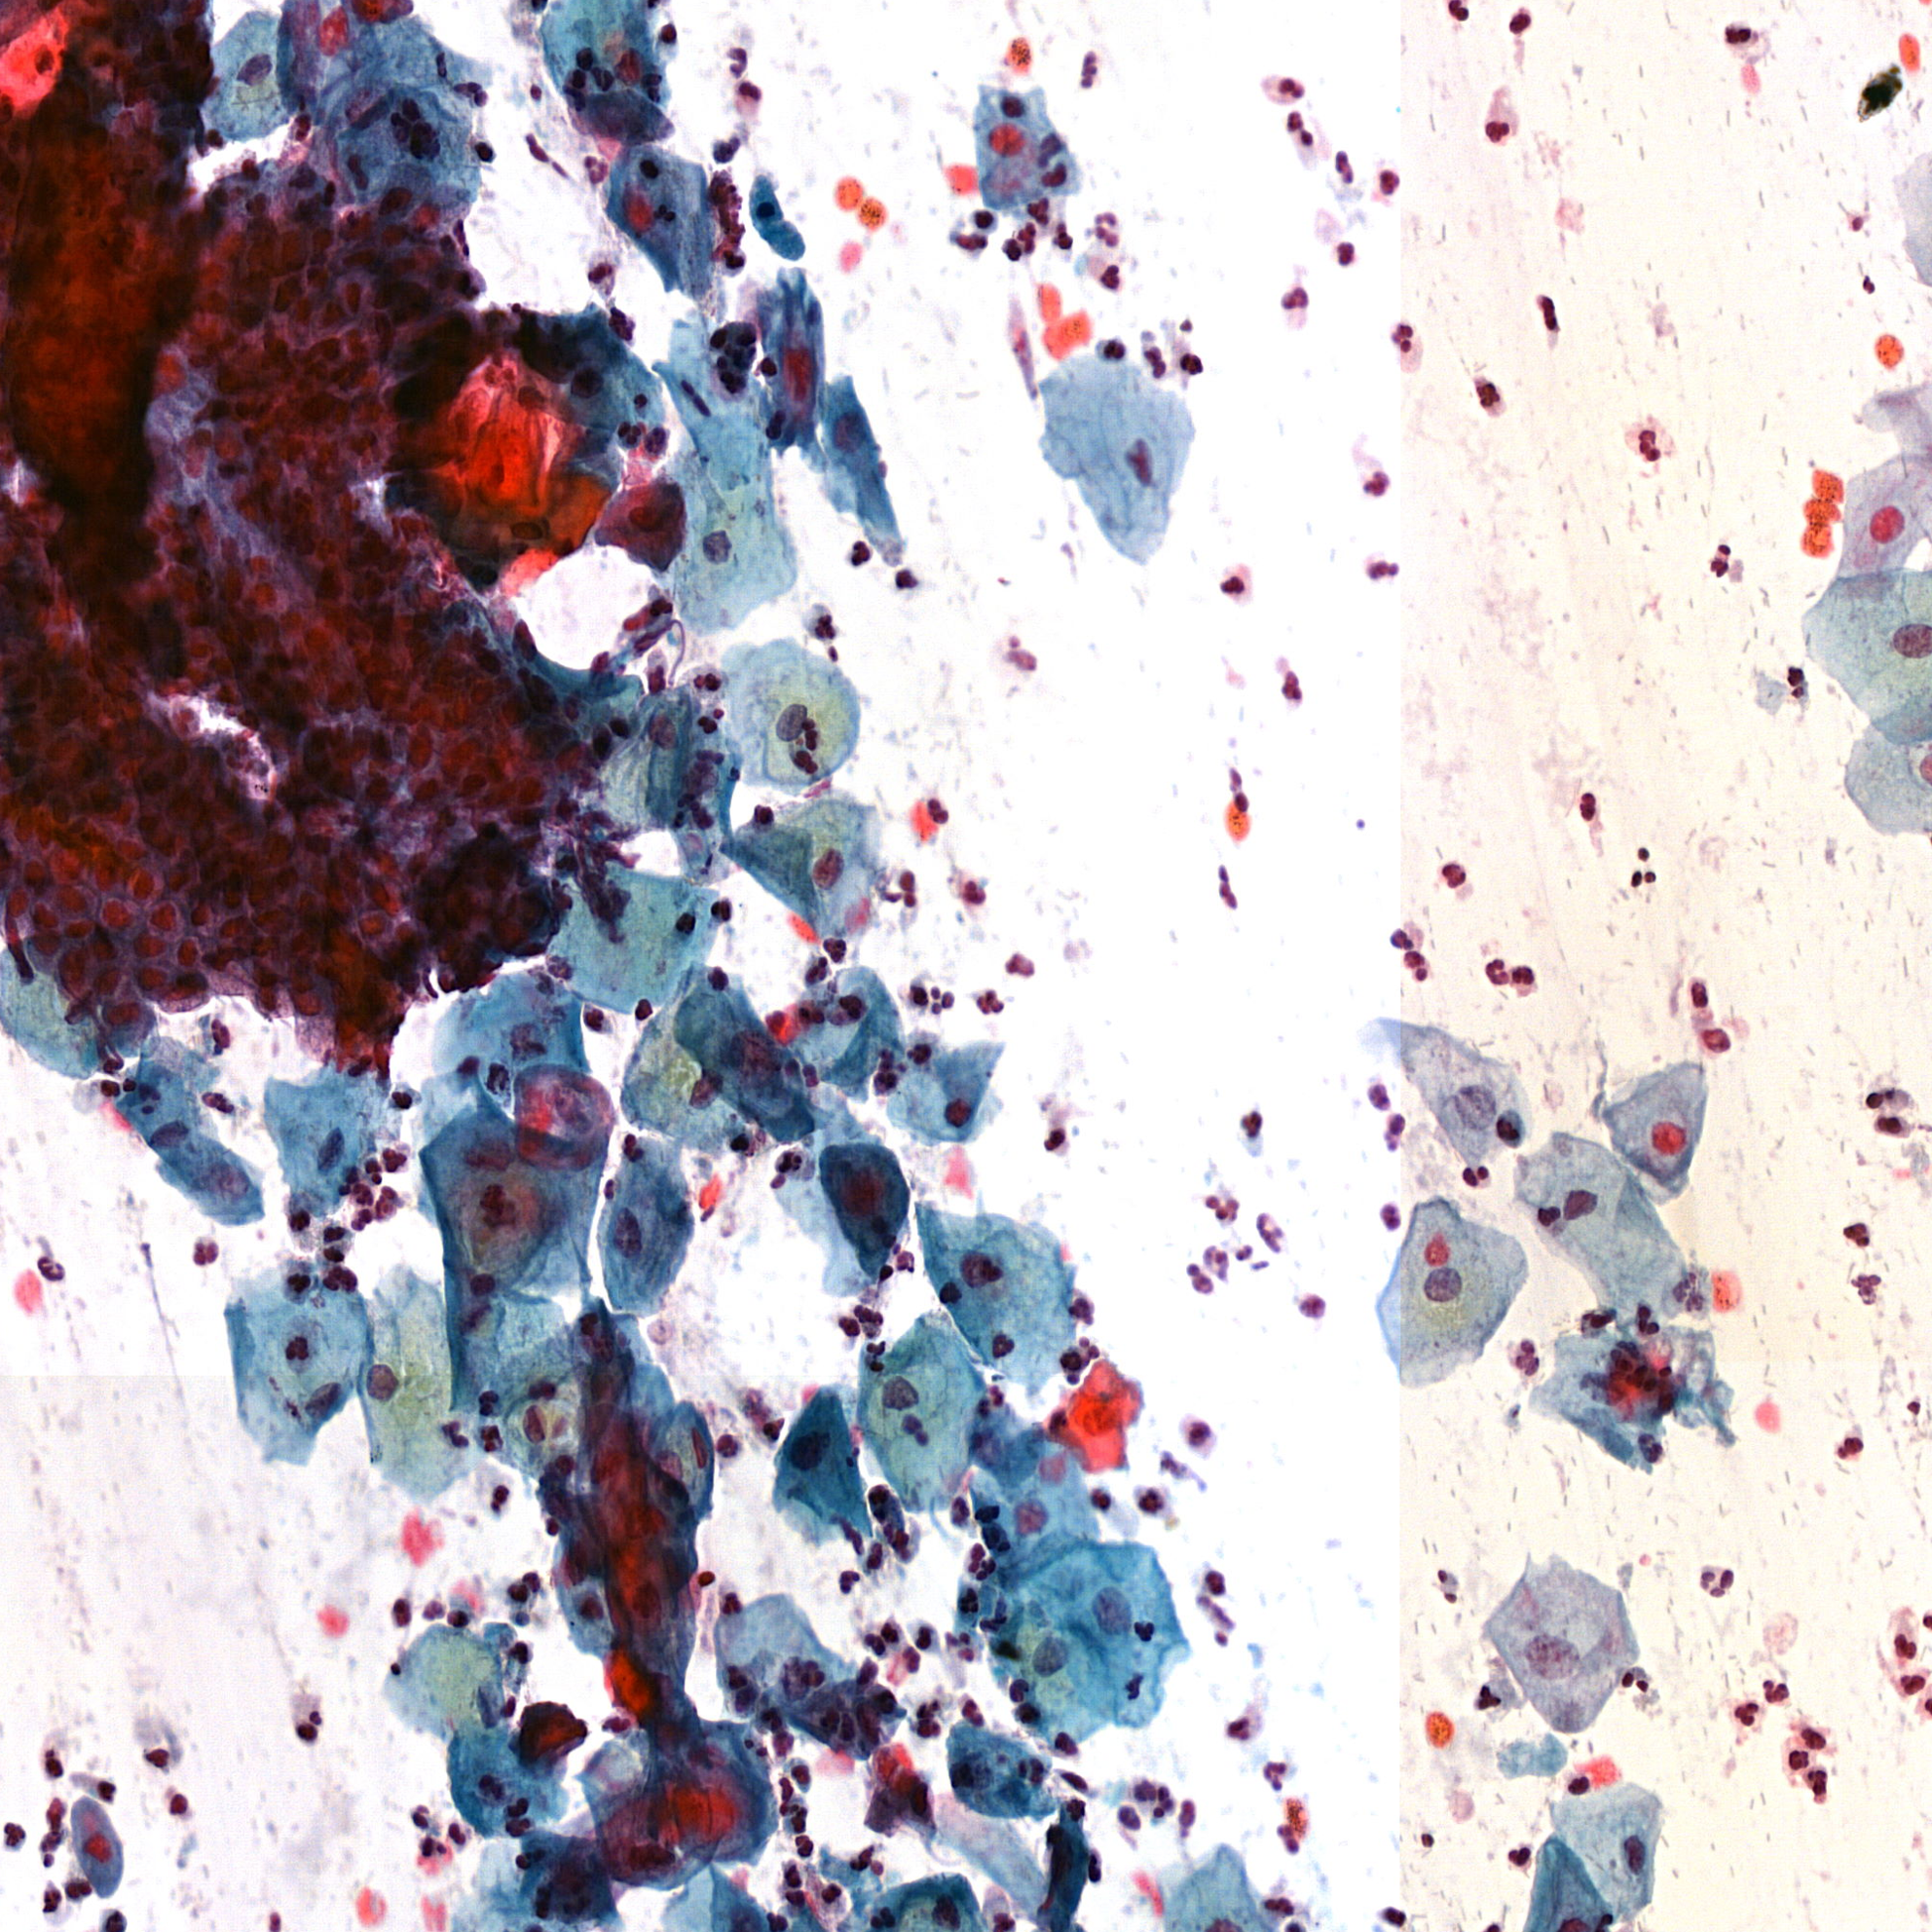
Cervical cytology (conventional smear), Papanicolaou stain.
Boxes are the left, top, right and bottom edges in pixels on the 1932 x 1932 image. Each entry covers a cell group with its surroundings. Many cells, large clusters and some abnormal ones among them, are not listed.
- left=952, top=262, right=1286, bottom=647: no epithelial abnormality (NILM)
- left=179, top=976, right=477, bottom=1303: no epithelial abnormality (NILM)
- left=511, top=1626, right=858, bottom=1932: epithelial cell abnormality